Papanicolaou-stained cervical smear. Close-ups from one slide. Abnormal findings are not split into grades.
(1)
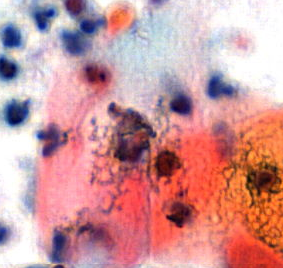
Read as not suitable for evaluation.
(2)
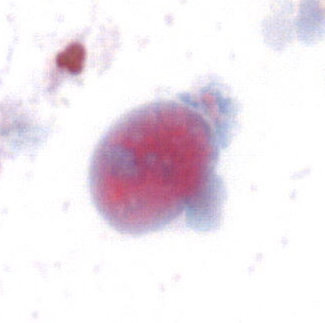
Interpretation: not suitable for evaluation.